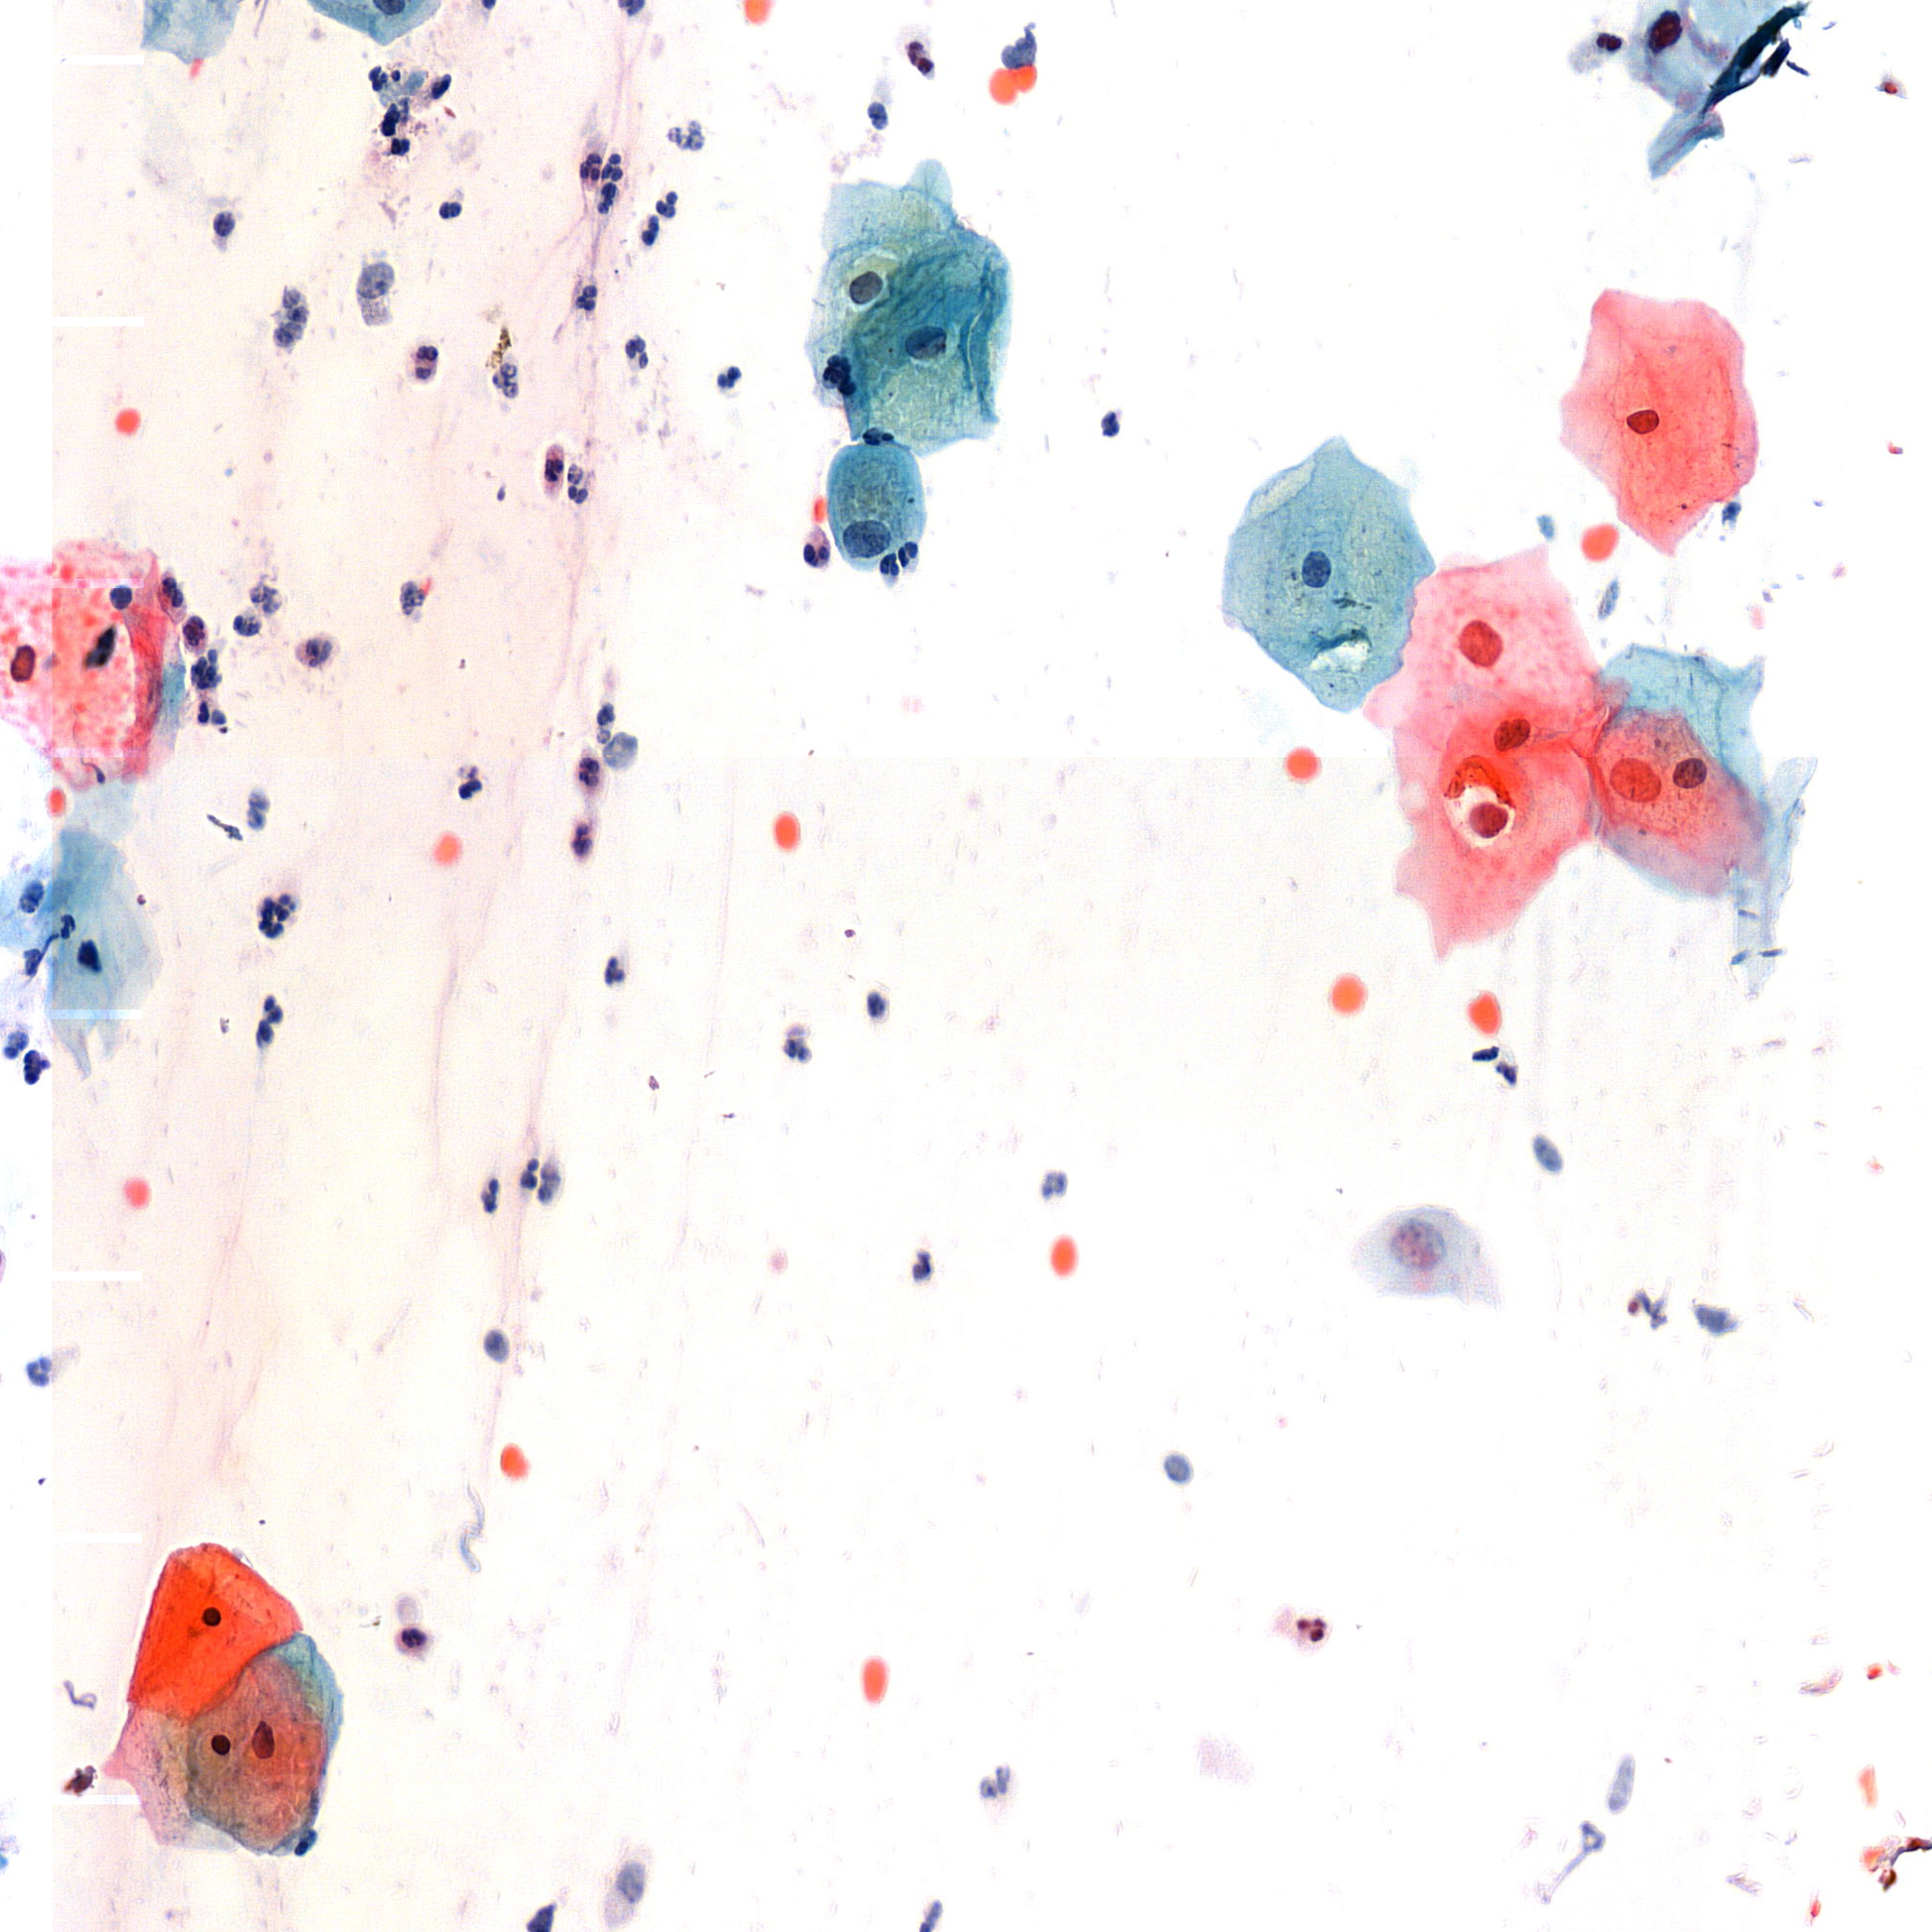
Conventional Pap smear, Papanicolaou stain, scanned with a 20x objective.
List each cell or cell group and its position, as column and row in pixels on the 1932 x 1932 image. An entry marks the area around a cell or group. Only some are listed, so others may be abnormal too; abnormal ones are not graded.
Normal, NILM: column 1656, row 385; column 1325, row 556; column 230, row 1741